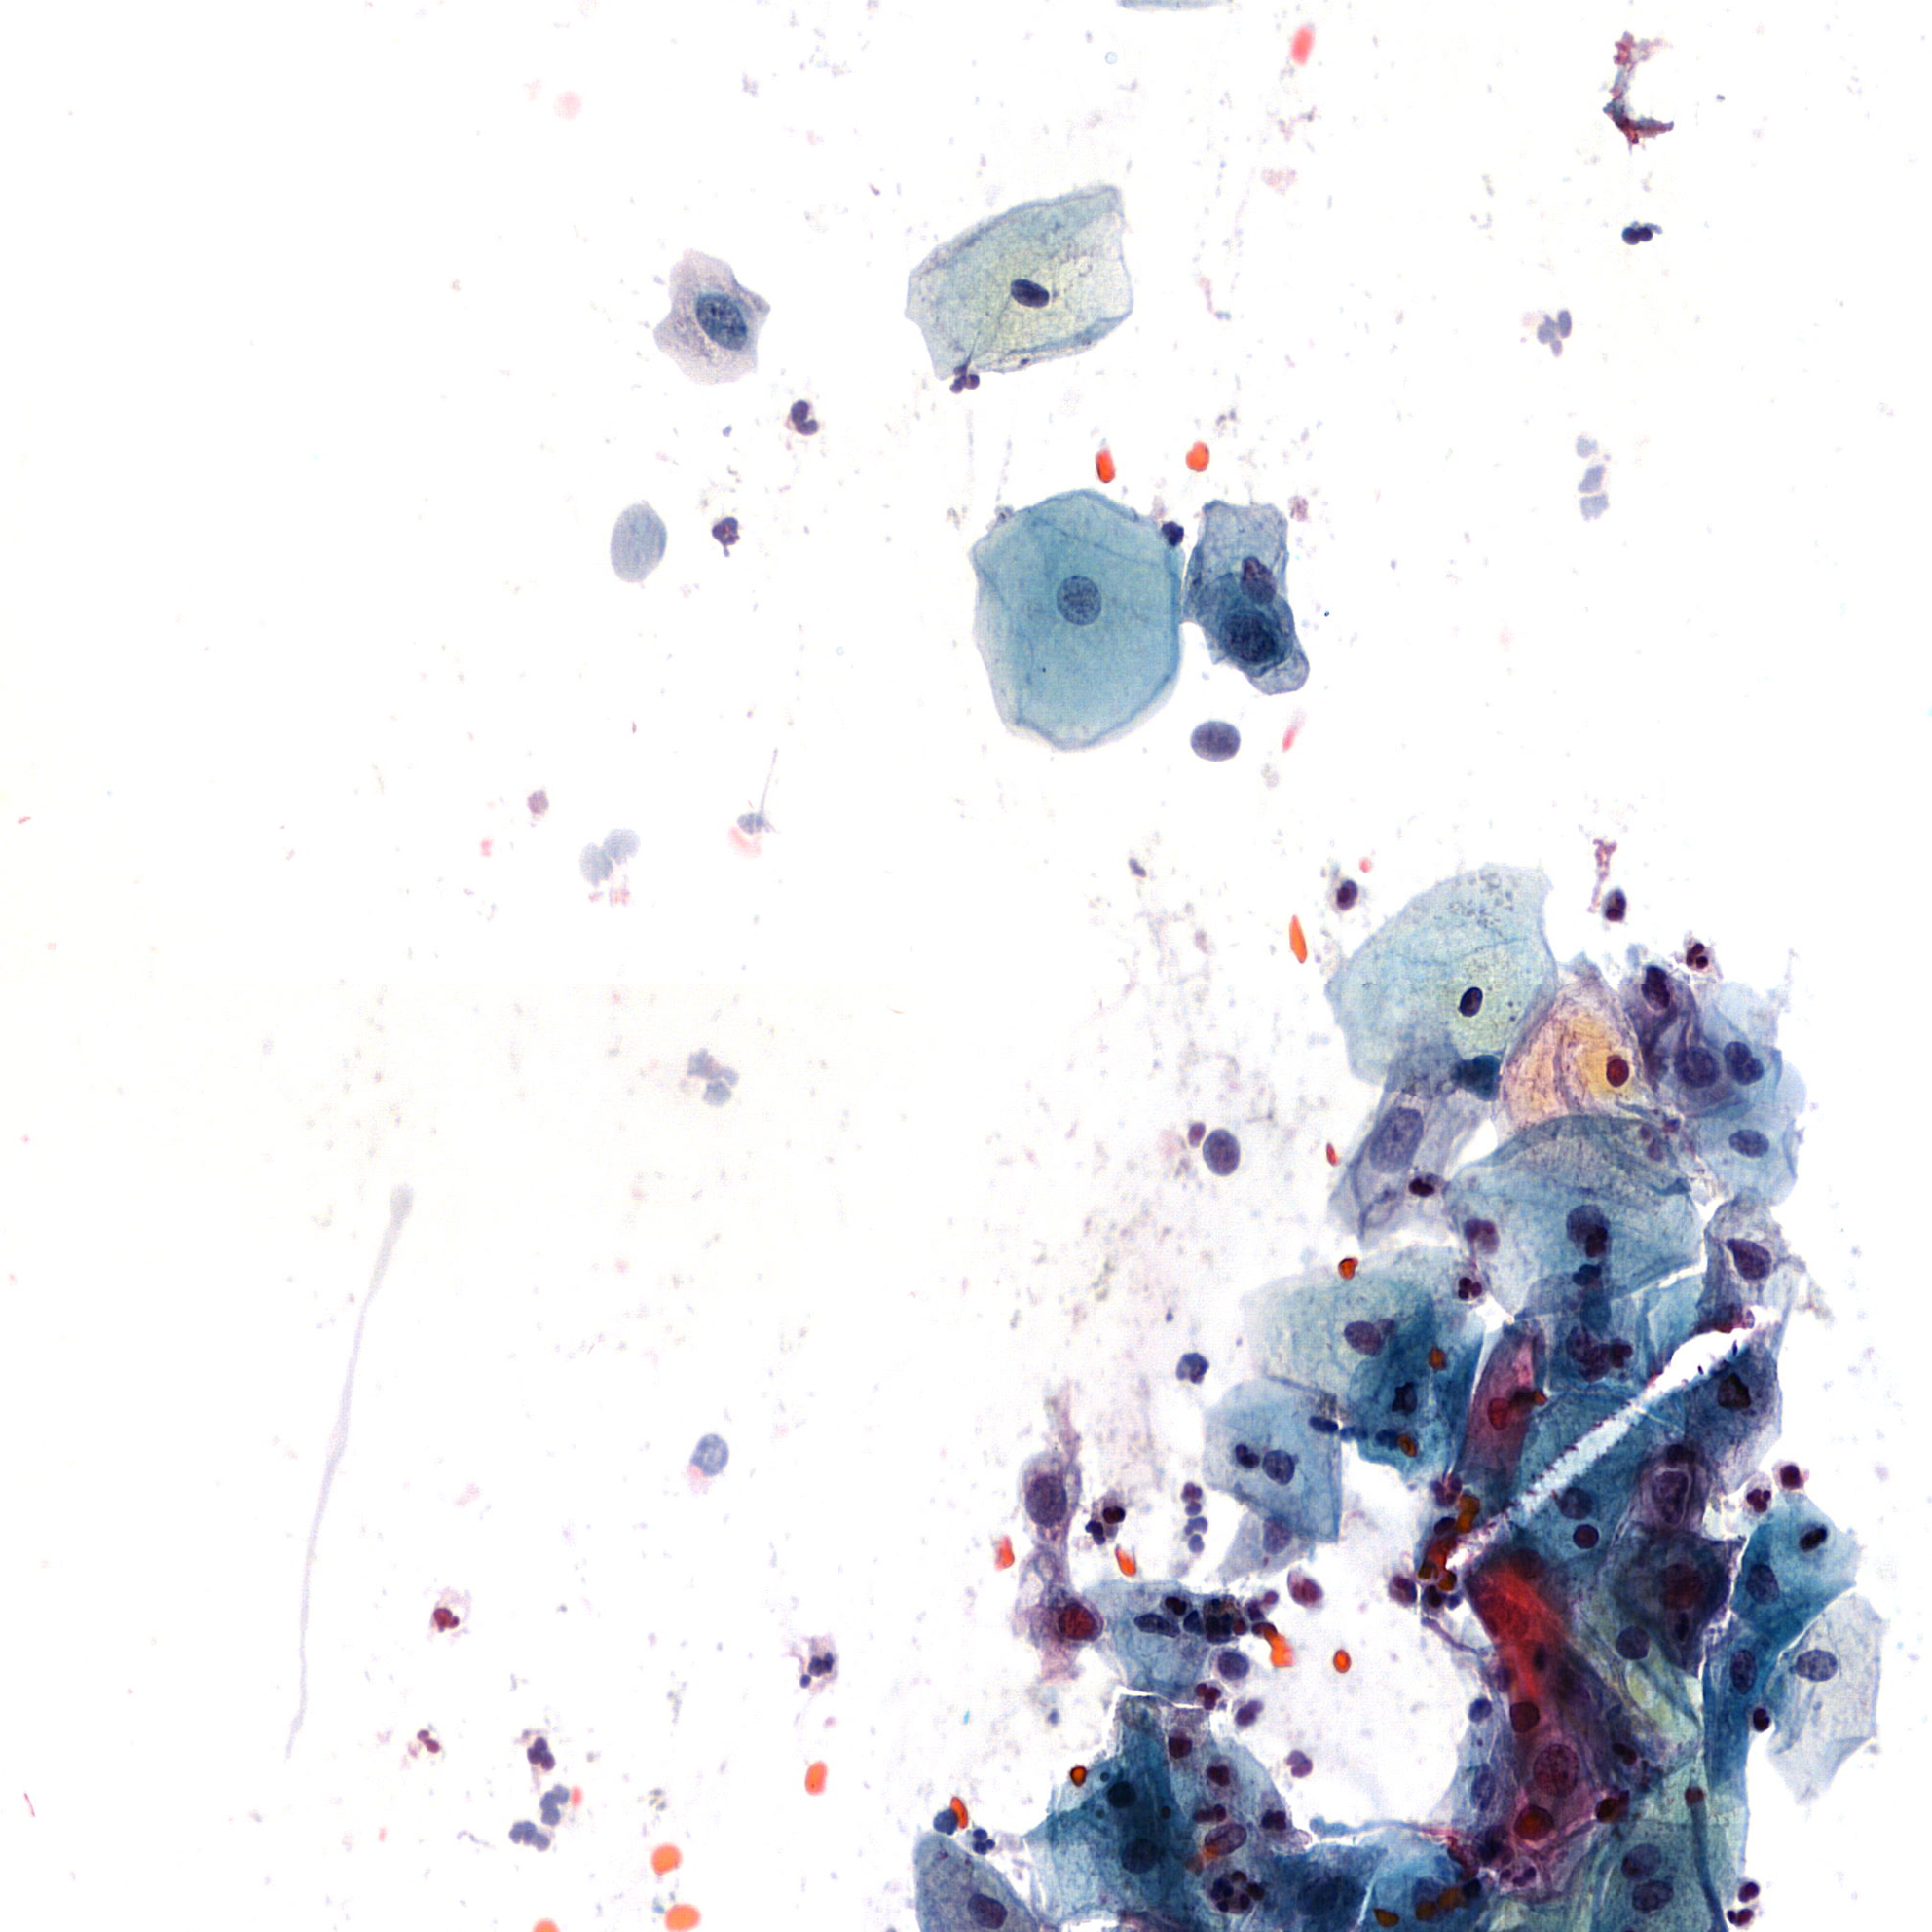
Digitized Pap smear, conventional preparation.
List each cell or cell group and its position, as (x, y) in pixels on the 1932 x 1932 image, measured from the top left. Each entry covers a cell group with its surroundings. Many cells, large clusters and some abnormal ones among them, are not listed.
Abnormal epithelial cells: (1668, 1877); (985, 1884); (1461, 1919)
No epithelial abnormality (NILM): (1514, 954)